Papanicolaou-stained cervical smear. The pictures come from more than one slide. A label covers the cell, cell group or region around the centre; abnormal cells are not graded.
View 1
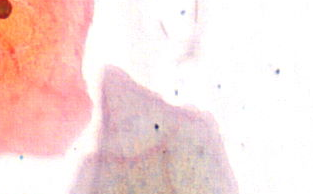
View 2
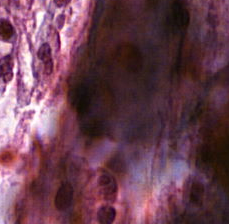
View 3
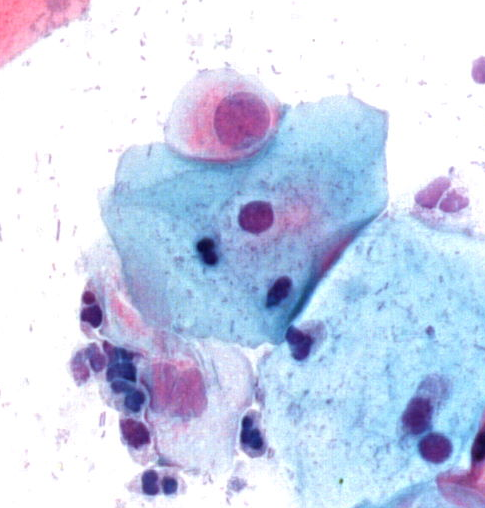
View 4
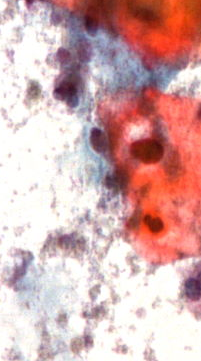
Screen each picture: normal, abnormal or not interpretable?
View 1: not suitable for evaluation
View 2: not suitable for evaluation
View 3: abnormal cells (epithelial cell abnormality)
View 4: normal, NILM